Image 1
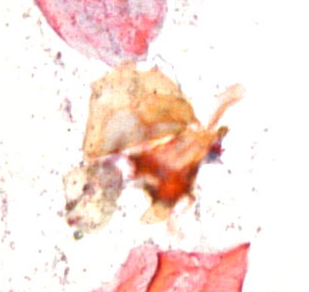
Cervical cytology (conventional smear), Papanicolaou stain.
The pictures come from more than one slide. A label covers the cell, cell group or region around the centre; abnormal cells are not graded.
Seen here: not interpretable.
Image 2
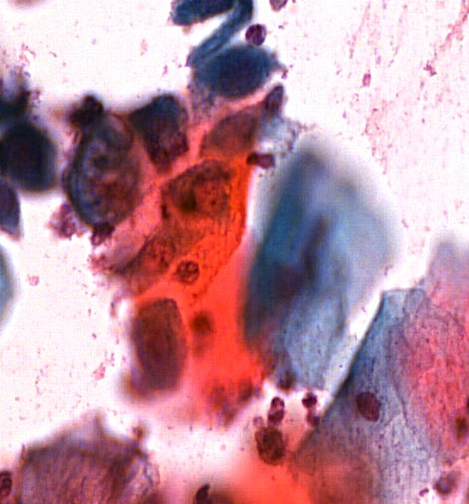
Read as epithelial cell abnormality.
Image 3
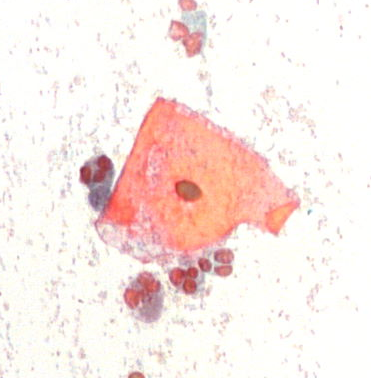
Seen here: negative for intraepithelial lesion or malignancy (NILM).
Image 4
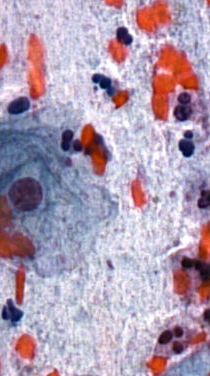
Interpretation: negative for intraepithelial lesion or malignancy (NILM).
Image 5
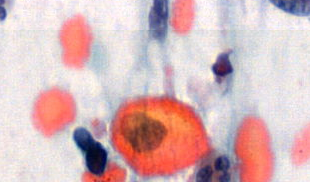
Epithelial cell abnormality.